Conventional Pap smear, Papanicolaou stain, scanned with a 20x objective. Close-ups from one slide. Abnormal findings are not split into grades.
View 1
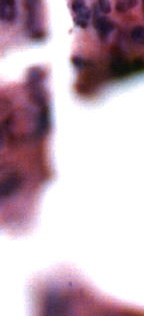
Read as not suitable for evaluation.
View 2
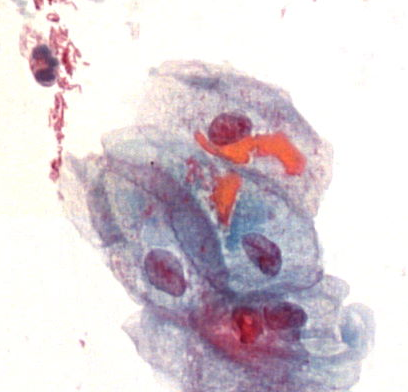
Interpretation: abnormal epithelial cells.
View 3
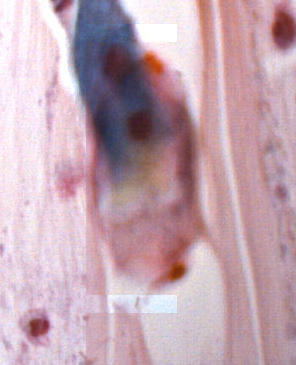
Seen here: not suitable for evaluation.
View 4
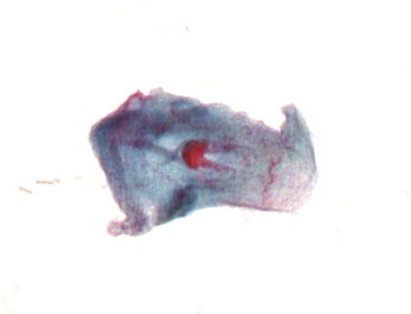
Classified as normal, NILM.